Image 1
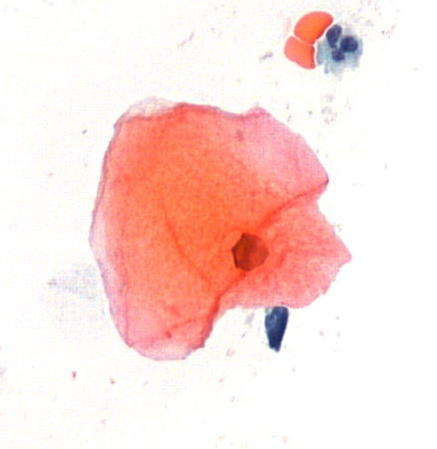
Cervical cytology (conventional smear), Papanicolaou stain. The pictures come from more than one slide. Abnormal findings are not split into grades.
Normal cells (NILM).
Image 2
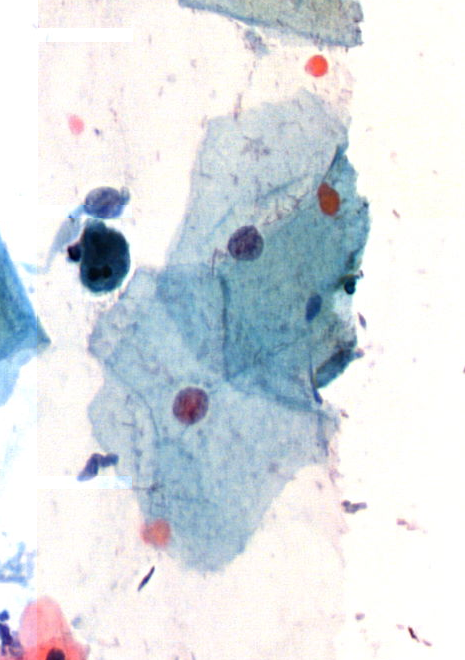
Seen here: normal cells (NILM).
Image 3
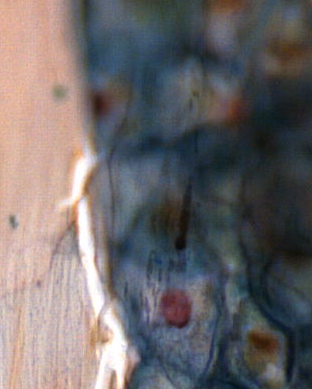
Read as normal cells (NILM).